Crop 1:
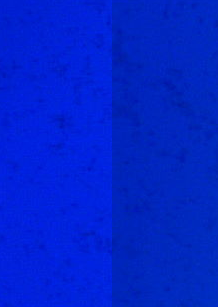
Digitized Pap smear, conventional preparation.
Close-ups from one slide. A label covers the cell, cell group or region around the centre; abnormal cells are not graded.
Interpretation: not suitable for evaluation.
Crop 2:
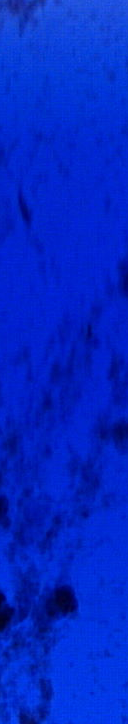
Interpretation: not suitable for evaluation.